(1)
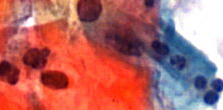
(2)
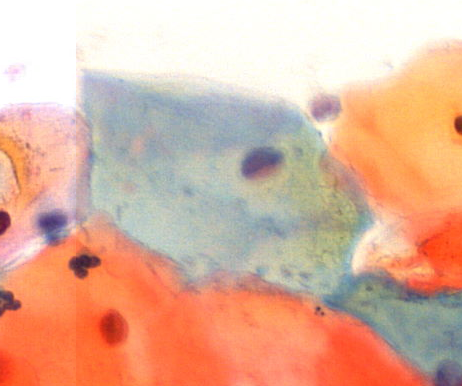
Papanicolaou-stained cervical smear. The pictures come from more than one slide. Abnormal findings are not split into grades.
Image 1: unsuitable for assessment
Image 2: normal cells (NILM)